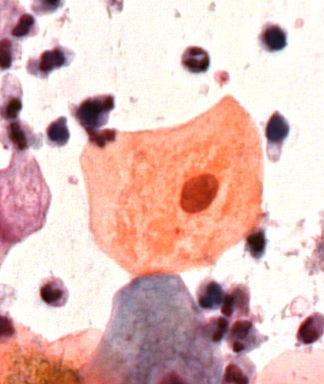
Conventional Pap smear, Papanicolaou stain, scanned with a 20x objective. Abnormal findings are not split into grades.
Abnormal cells (epithelial cell abnormality).